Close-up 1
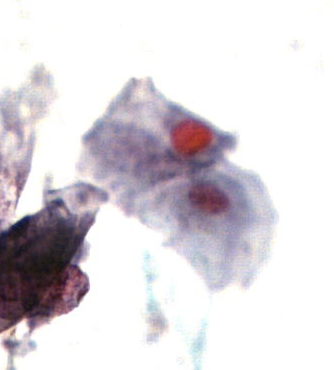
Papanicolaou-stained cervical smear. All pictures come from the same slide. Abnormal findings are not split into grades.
Screening result: no epithelial abnormality (NILM)
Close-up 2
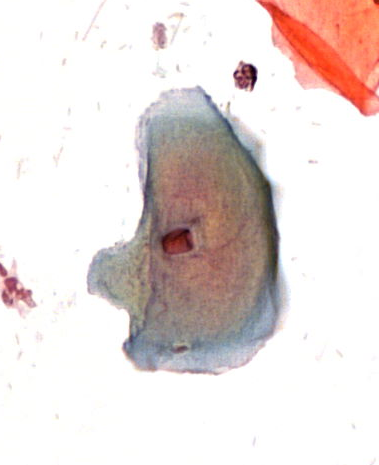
Screening result: no epithelial abnormality (NILM)